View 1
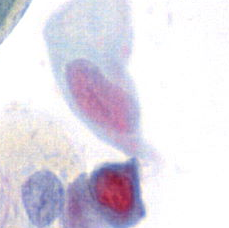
Papanicolaou-stained cervical smear.
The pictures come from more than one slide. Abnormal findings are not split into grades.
Screening result: epithelial cell abnormality
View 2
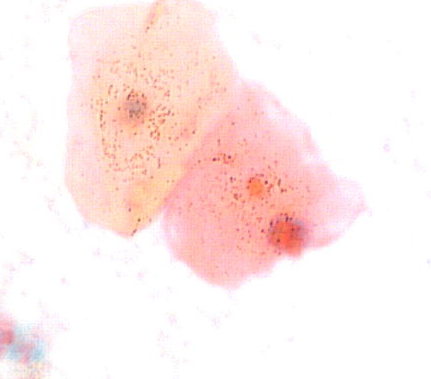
Screening result: not suitable for evaluation
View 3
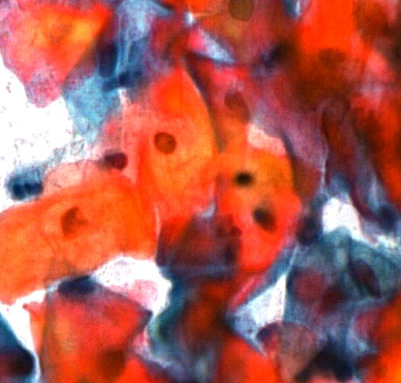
Screening result: no epithelial abnormality (NILM)
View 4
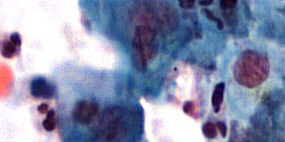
Screening result: no epithelial abnormality (NILM)
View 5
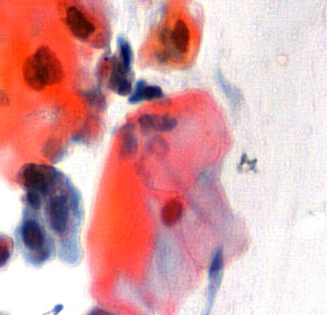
Screening result: no epithelial abnormality (NILM)
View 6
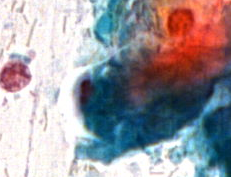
Screening result: not suitable for evaluation
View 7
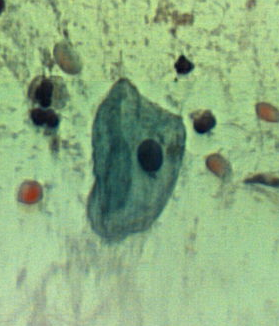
Screening result: no epithelial abnormality (NILM)
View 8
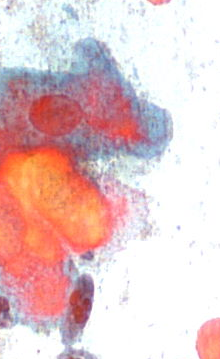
Screening result: epithelial cell abnormality